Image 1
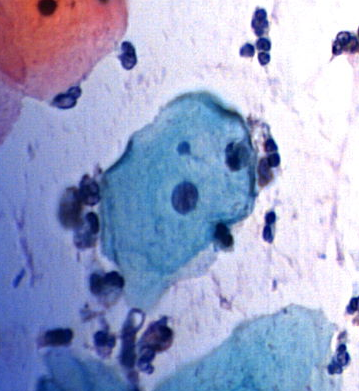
Cervical cytology (conventional smear), Papanicolaou stain.
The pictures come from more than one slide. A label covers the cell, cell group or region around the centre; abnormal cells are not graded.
Screening result: normal, NILM
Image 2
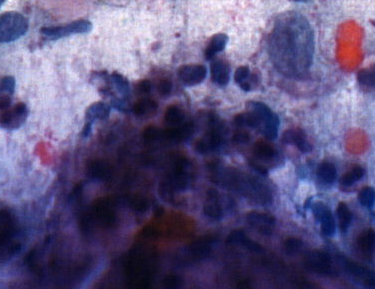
Screening result: abnormal cells (epithelial cell abnormality)
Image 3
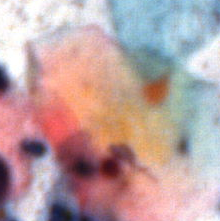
Screening result: not interpretable